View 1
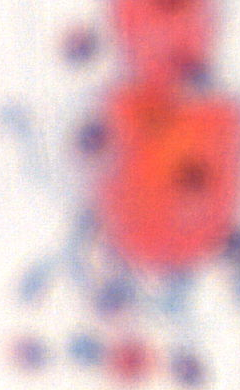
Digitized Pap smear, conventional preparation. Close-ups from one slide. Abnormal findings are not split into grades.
Screening result: not suitable for evaluation
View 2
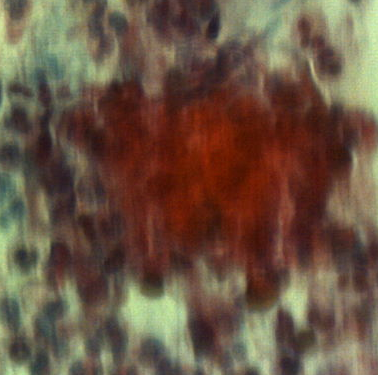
Screening result: not suitable for evaluation